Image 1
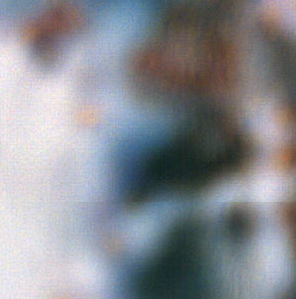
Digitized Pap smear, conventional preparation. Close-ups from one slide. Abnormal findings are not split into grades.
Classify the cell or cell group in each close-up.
Seen here: not suitable for evaluation.
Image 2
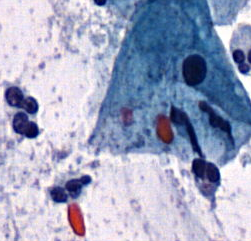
Interpretation: negative for intraepithelial lesion or malignancy (NILM).
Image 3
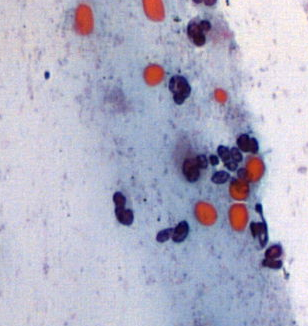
Read as not suitable for evaluation.
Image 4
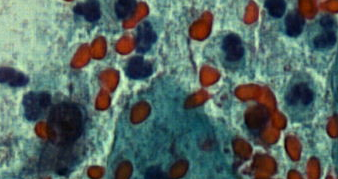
Not suitable for evaluation.
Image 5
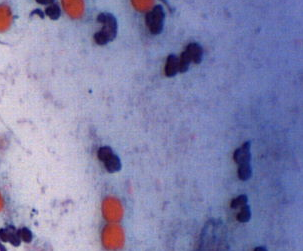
Not suitable for evaluation.